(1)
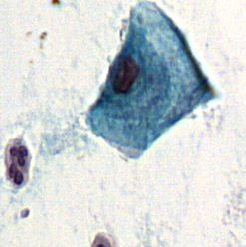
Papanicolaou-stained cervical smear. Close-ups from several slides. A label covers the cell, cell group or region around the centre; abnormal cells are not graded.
Read as normal cells (NILM).
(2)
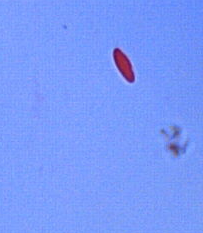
Seen here: not suitable for evaluation.
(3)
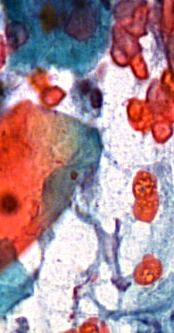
Not suitable for evaluation.
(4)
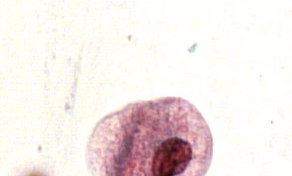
Read as abnormal cells (epithelial cell abnormality).
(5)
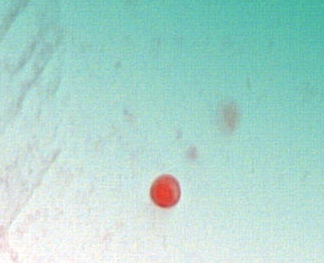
Not suitable for evaluation.
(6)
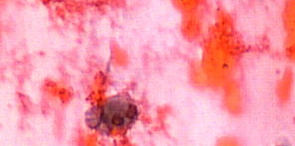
Seen here: not suitable for evaluation.
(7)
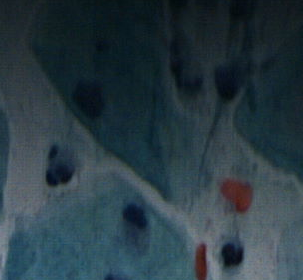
Interpretation: not suitable for evaluation.
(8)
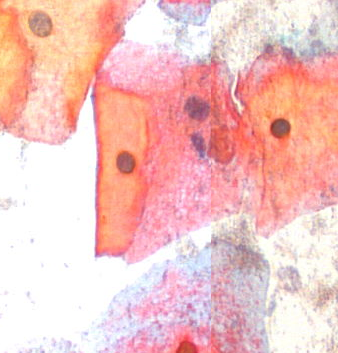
Interpretation: normal cells (NILM).